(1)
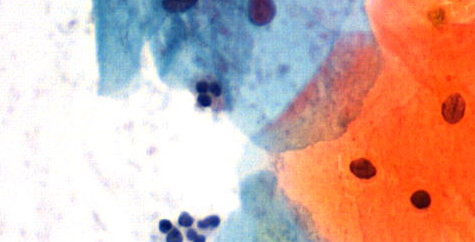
Conventional Pap smear, Papanicolaou stain, scanned with a 20x objective.
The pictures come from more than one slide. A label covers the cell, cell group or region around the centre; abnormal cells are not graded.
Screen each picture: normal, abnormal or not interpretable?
Classified as negative for intraepithelial lesion or malignancy (NILM).
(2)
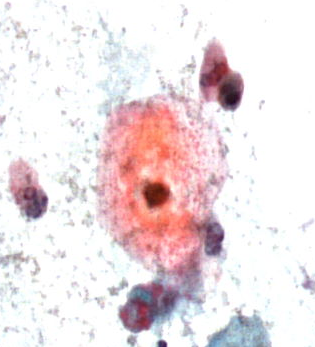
Read as not suitable for evaluation.
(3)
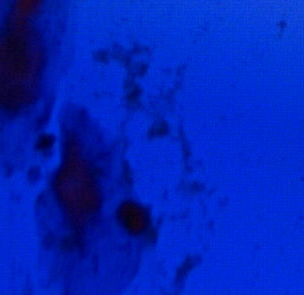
Interpretation: not suitable for evaluation.
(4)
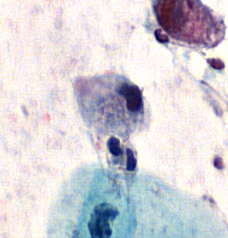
Not suitable for evaluation.
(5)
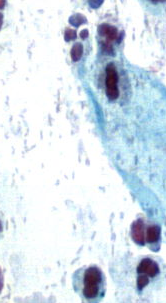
Read as not suitable for evaluation.
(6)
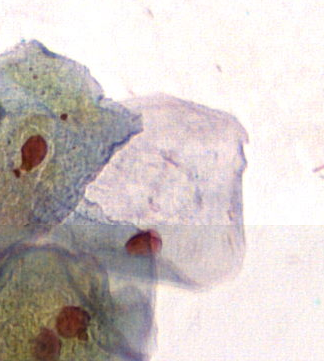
Classified as negative for intraepithelial lesion or malignancy (NILM).